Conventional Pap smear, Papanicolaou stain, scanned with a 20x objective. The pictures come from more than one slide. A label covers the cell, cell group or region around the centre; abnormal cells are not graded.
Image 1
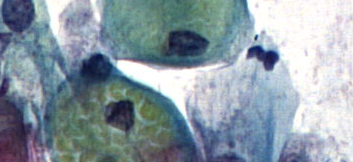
Seen here: normal cells (NILM).
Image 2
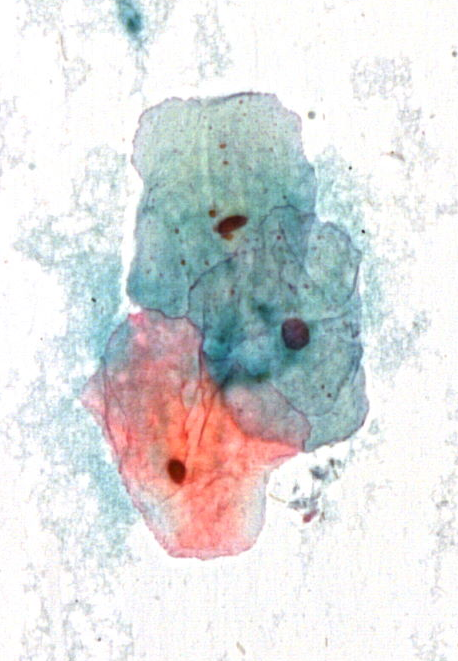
Seen here: normal cells (NILM).
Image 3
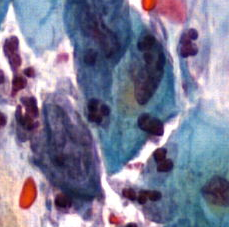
Classified as epithelial cell abnormality.
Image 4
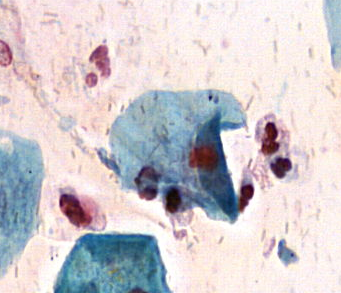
Read as normal cells (NILM).
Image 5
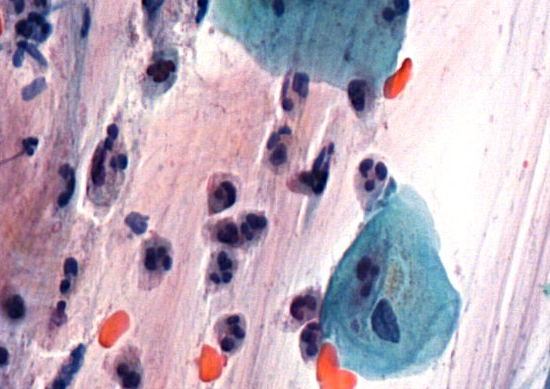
Classified as epithelial cell abnormality.
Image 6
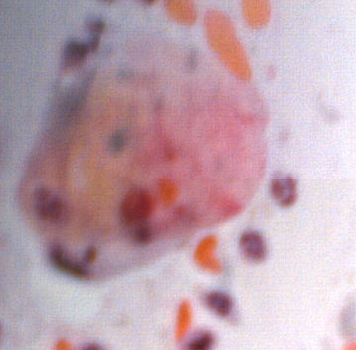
Seen here: not suitable for evaluation.